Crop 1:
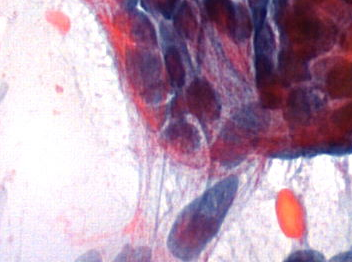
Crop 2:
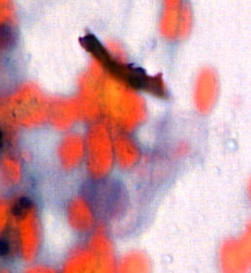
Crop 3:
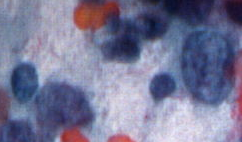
Papanicolaou-stained cervical smear.
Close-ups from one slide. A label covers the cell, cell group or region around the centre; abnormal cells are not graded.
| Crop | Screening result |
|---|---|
| 1 | abnormal cells (epithelial cell abnormality) |
| 2 | abnormal cells (epithelial cell abnormality) |
| 3 | abnormal cells (epithelial cell abnormality) |